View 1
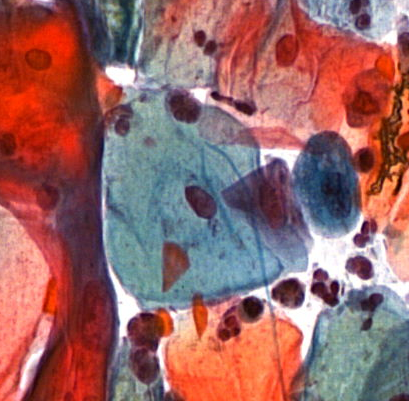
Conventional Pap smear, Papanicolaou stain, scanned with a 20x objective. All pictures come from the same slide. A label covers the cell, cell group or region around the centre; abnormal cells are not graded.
Seen here: negative for intraepithelial lesion or malignancy (NILM).
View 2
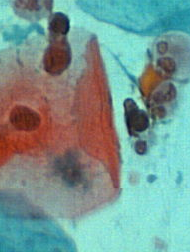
Classified as negative for intraepithelial lesion or malignancy (NILM).
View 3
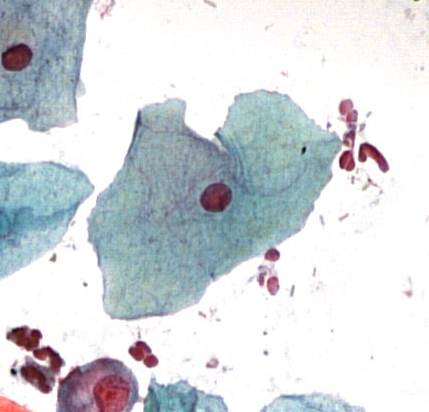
Negative for intraepithelial lesion or malignancy (NILM).
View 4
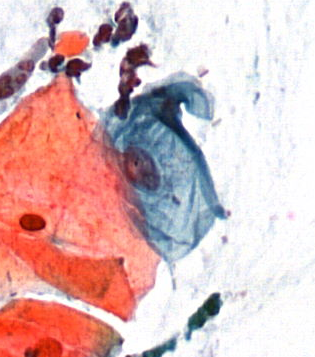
Classified as negative for intraepithelial lesion or malignancy (NILM).
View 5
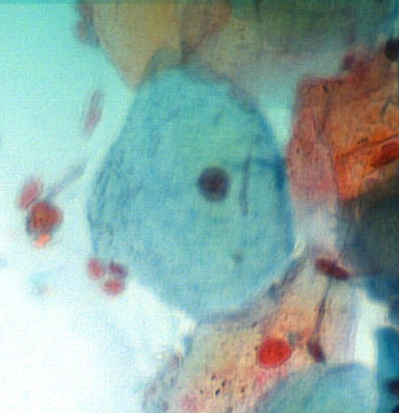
Interpretation: negative for intraepithelial lesion or malignancy (NILM).